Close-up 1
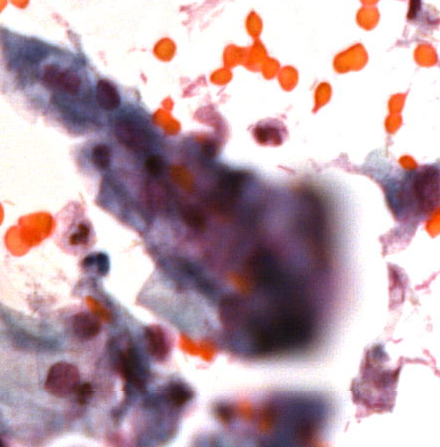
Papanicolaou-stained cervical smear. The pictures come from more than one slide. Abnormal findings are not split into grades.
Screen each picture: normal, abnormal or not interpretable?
Interpretation: not interpretable.
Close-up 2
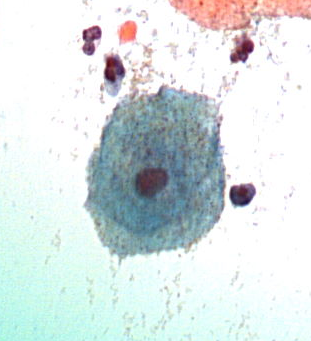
Interpretation: negative for intraepithelial lesion or malignancy (NILM).
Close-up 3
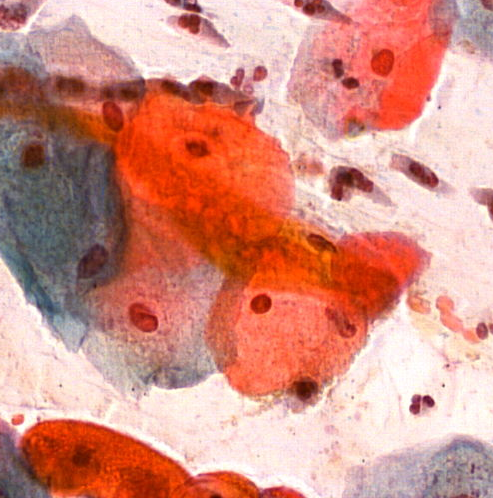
Negative for intraepithelial lesion or malignancy (NILM).
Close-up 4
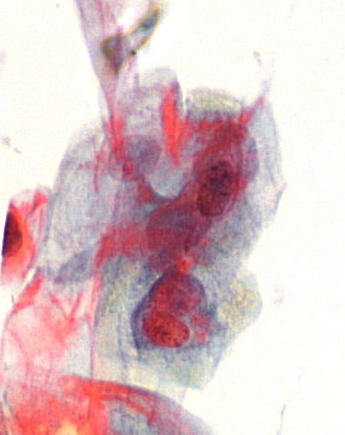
Read as abnormal epithelial cells.
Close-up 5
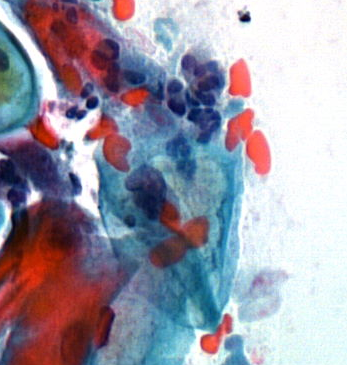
Read as abnormal epithelial cells.